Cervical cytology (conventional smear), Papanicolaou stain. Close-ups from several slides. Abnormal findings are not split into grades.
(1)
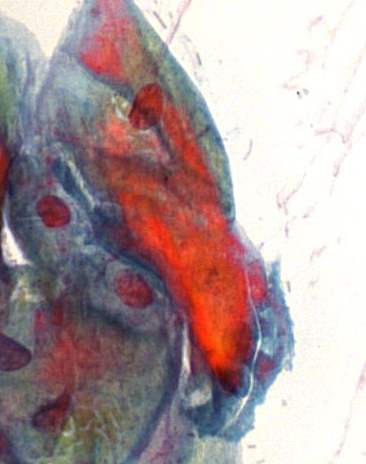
Seen here: no epithelial abnormality (NILM).
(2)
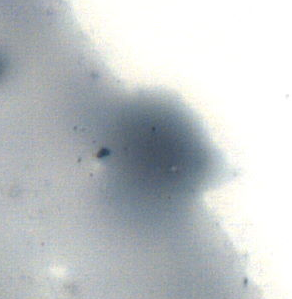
Classified as unsuitable for assessment.
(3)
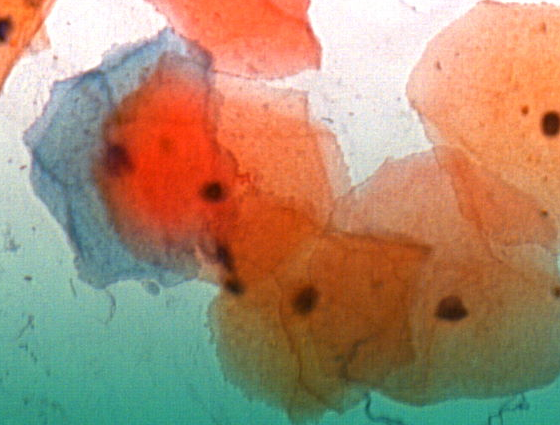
Classified as no epithelial abnormality (NILM).
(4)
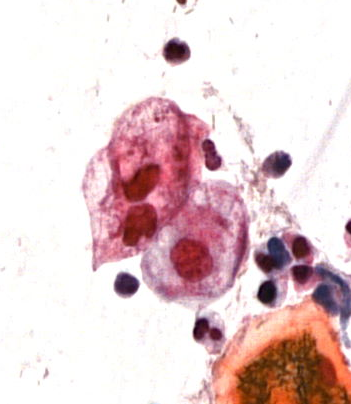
Interpretation: abnormal cells (epithelial cell abnormality).
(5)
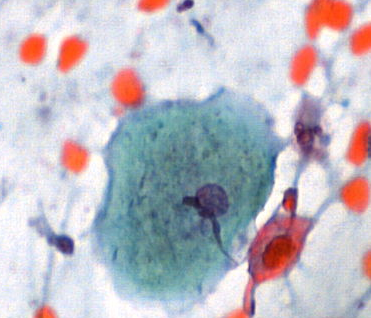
Interpretation: no epithelial abnormality (NILM).
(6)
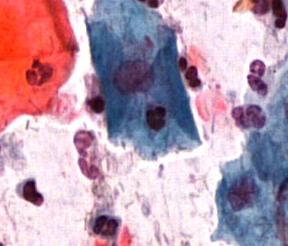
No epithelial abnormality (NILM).